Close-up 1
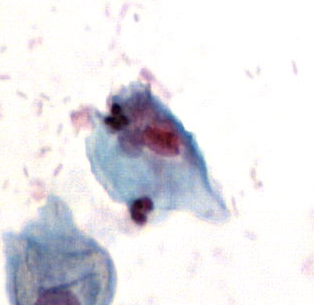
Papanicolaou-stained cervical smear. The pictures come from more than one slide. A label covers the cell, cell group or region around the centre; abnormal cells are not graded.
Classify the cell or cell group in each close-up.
Read as normal cells (NILM).
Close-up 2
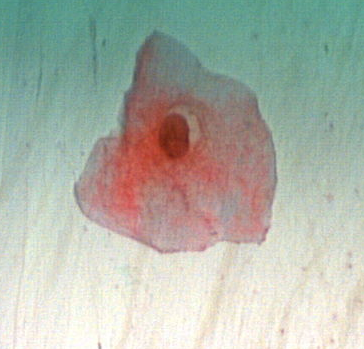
Classified as normal cells (NILM).
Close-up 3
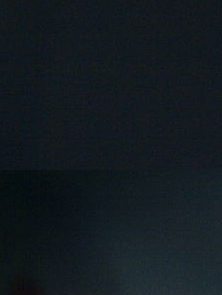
Classified as unsuitable for assessment.